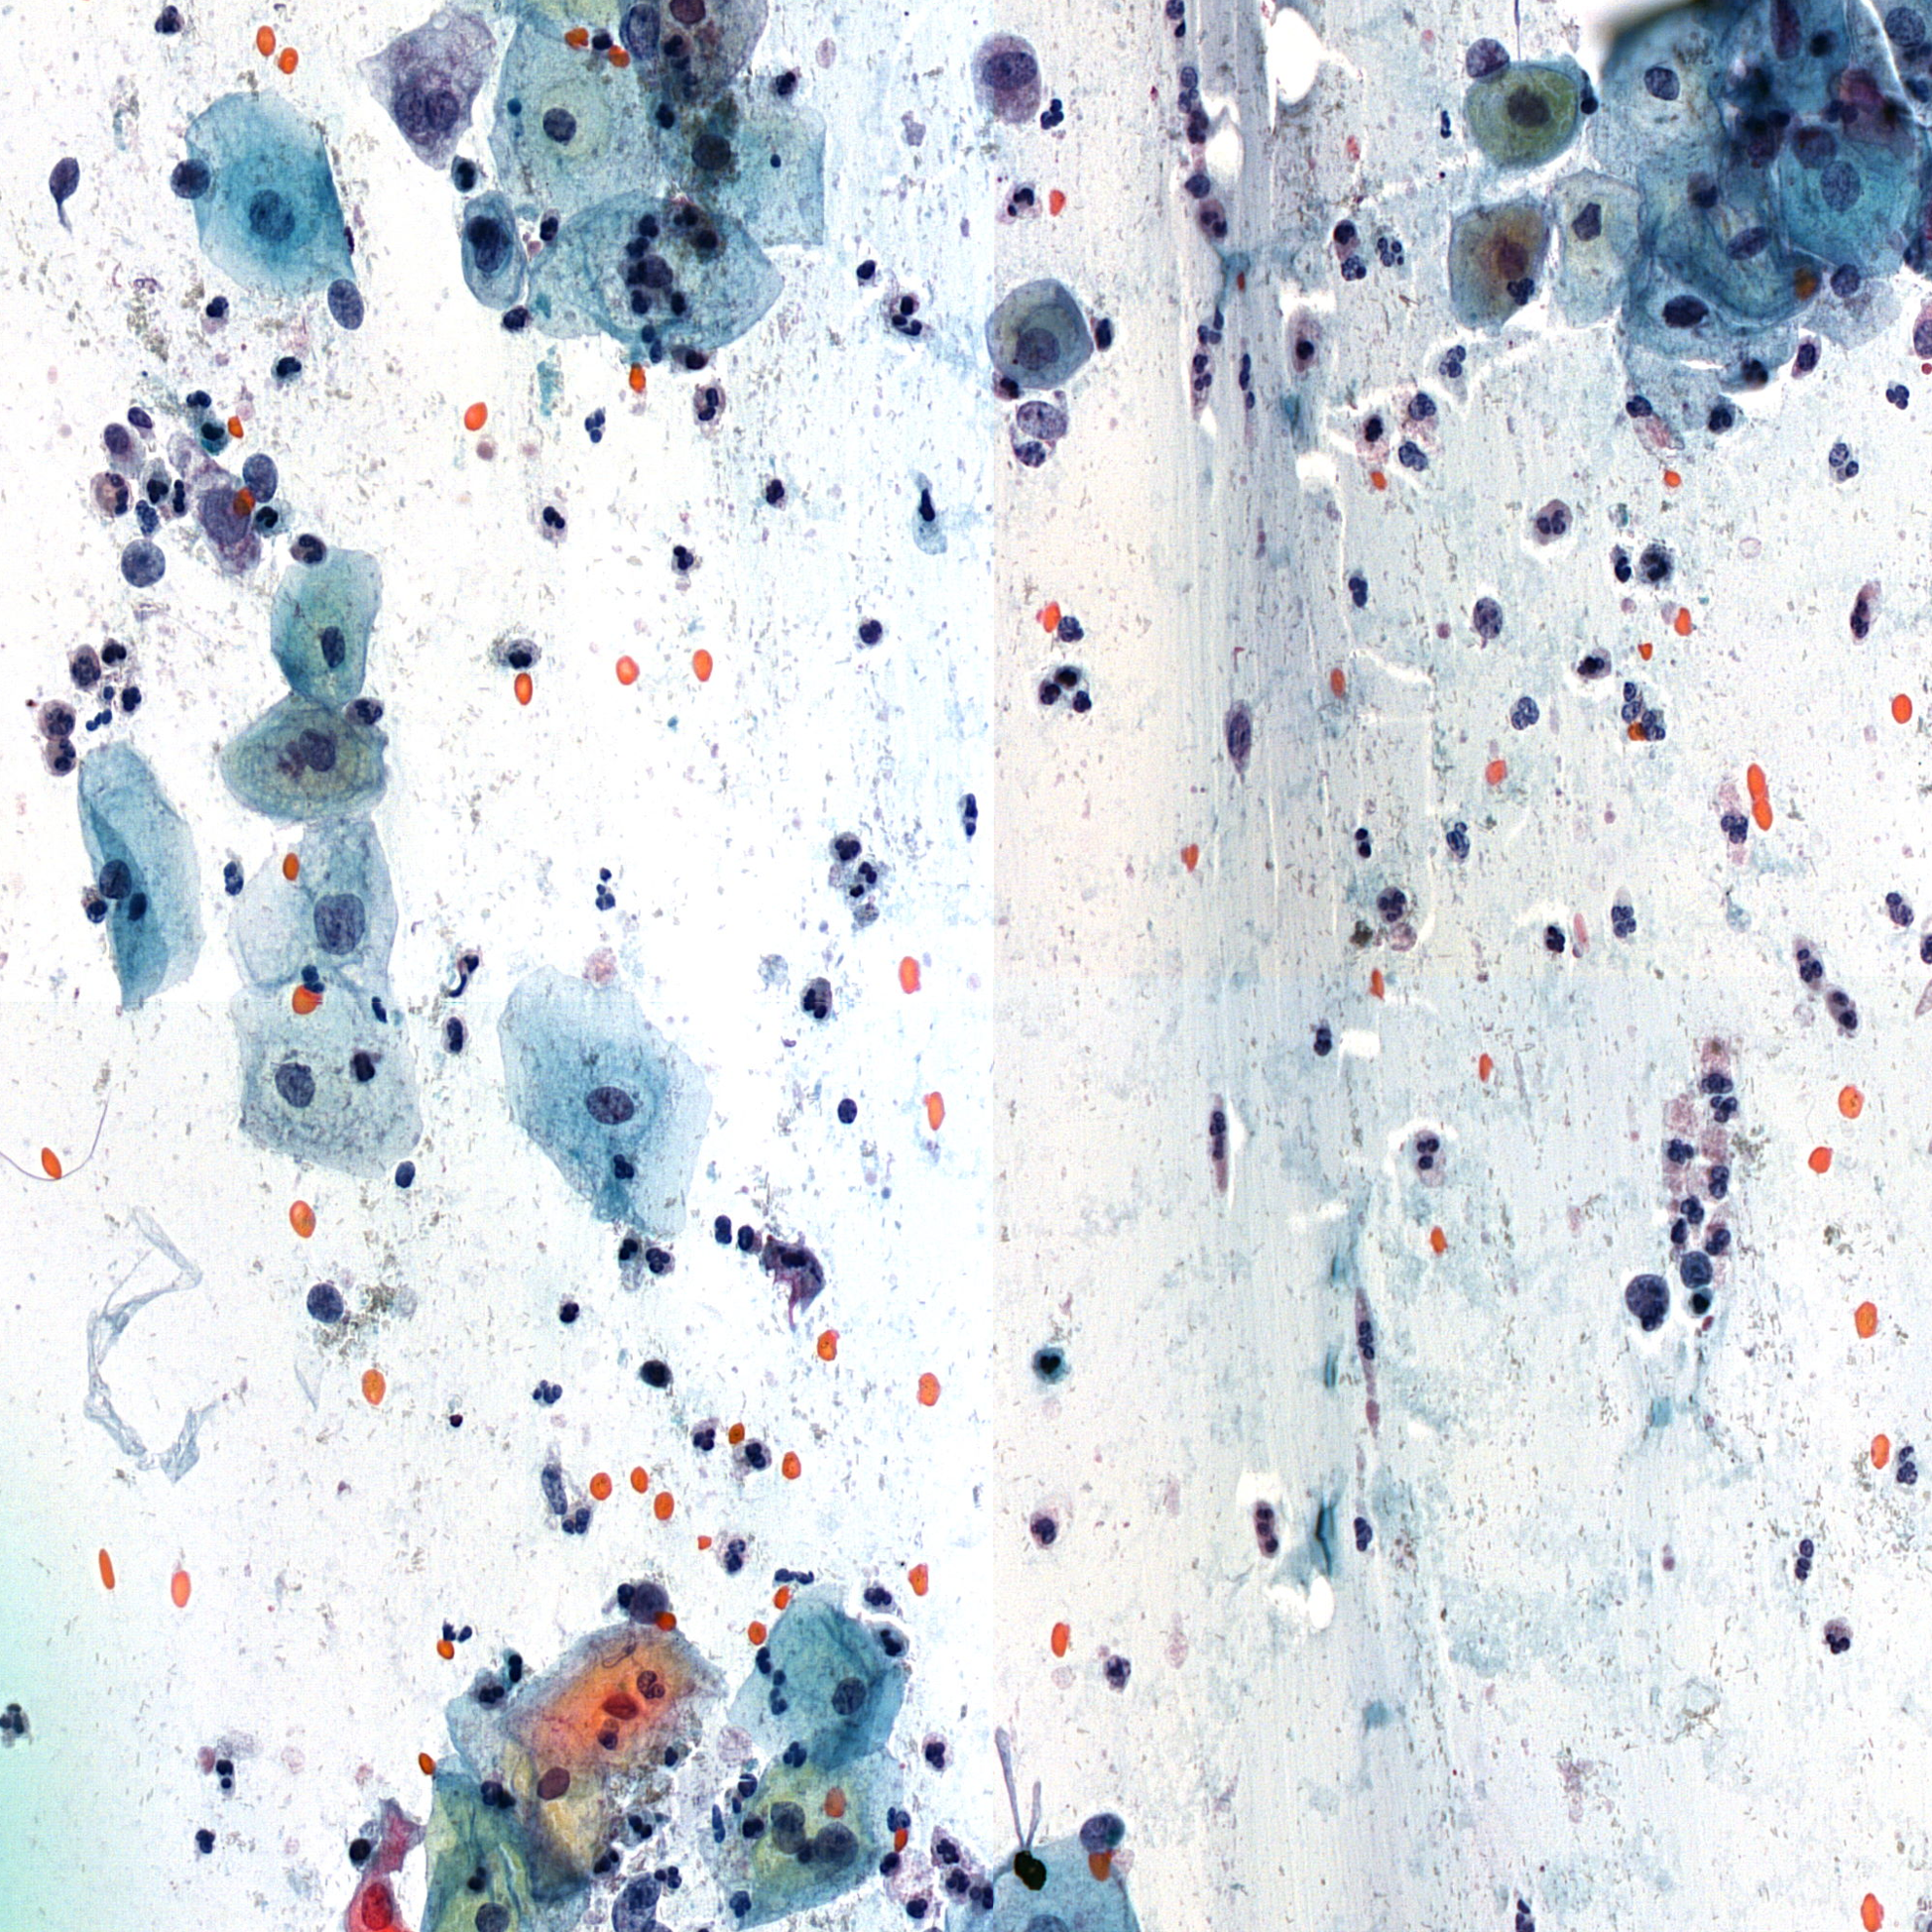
Cervical cytology (conventional smear), Papanicolaou stain.
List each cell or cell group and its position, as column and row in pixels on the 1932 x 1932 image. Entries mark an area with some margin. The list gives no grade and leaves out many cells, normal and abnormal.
Abnormal epithelial cells: column 1902, row 155; column 269, row 199; column 321, row 917; column 329, row 1084
No epithelial abnormality (NILM): column 1035, row 345; column 133, row 873; column 604, row 1099